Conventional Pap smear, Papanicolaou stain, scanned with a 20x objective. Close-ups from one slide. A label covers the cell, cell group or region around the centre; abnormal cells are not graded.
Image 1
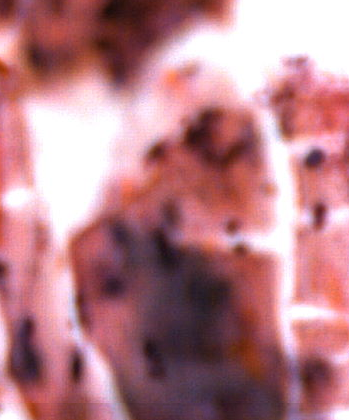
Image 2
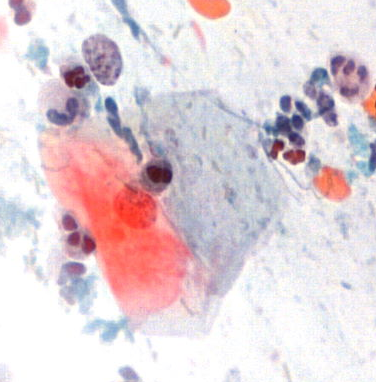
Image 1: unsuitable for assessment
Image 2: unsuitable for assessment